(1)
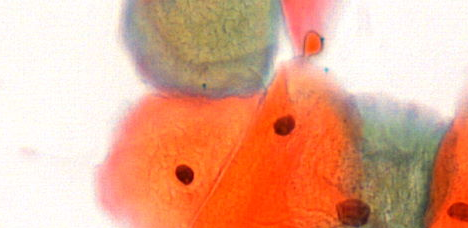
Conventional Pap smear, Papanicolaou stain, scanned with a 20x objective.
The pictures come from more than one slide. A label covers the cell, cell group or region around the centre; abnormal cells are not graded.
Screening result: normal cells (NILM)
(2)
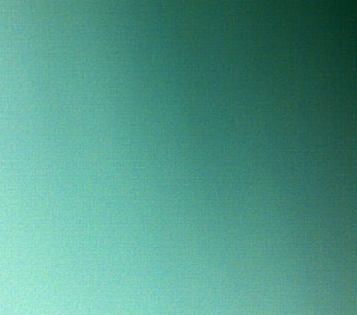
Screening result: not suitable for evaluation